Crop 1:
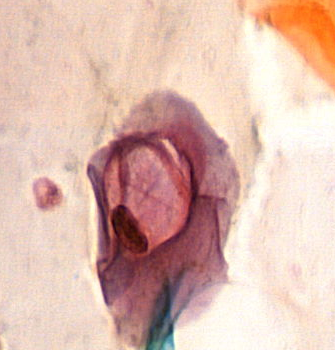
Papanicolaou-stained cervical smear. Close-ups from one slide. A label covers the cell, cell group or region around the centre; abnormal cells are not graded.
Read as abnormal cells (epithelial cell abnormality).
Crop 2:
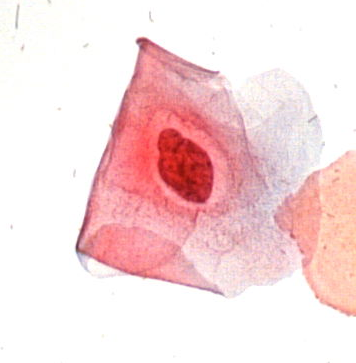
Seen here: abnormal cells (epithelial cell abnormality).
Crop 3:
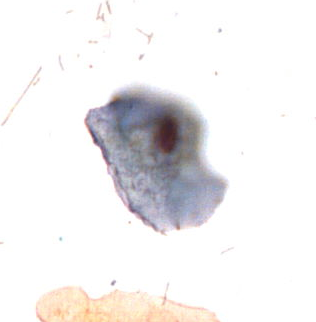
Seen here: negative for intraepithelial lesion or malignancy (NILM).